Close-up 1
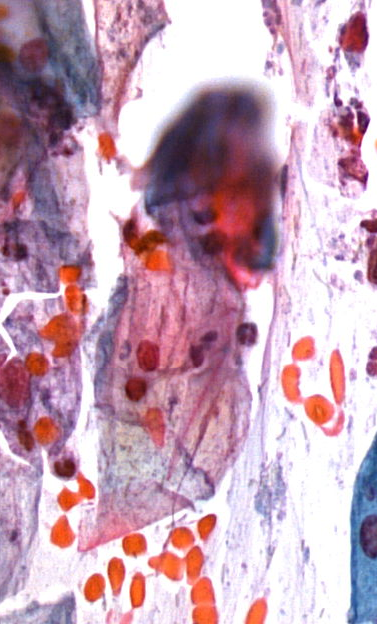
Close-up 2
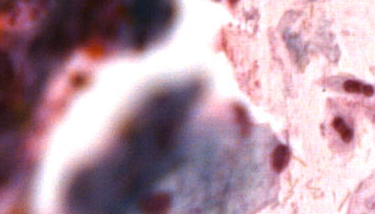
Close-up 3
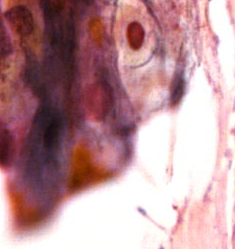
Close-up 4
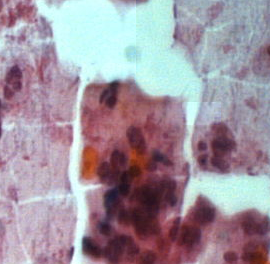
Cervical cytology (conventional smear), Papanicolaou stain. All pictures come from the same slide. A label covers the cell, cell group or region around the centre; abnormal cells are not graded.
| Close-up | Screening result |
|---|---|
| 1 | unsuitable for assessment |
| 2 | unsuitable for assessment |
| 3 | unsuitable for assessment |
| 4 | unsuitable for assessment |